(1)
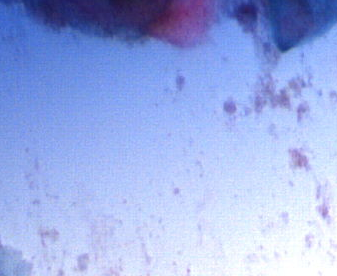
Digitized Pap smear, conventional preparation.
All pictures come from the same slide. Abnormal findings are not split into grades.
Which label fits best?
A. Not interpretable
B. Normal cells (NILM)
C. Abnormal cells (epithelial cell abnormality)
A. Not interpretable
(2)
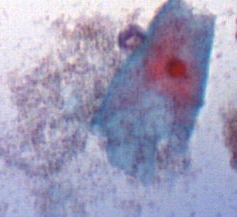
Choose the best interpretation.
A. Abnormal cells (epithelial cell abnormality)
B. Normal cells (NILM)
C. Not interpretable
C. Not interpretable